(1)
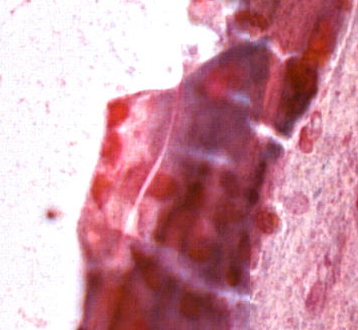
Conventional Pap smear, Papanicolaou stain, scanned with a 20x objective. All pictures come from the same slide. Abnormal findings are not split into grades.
Seen here: not suitable for evaluation.
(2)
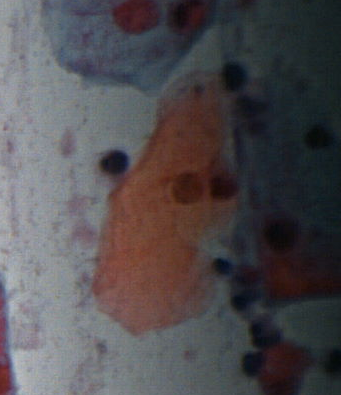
Classified as not suitable for evaluation.
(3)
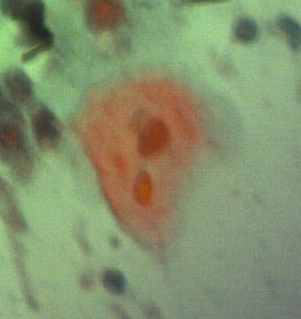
Seen here: not suitable for evaluation.
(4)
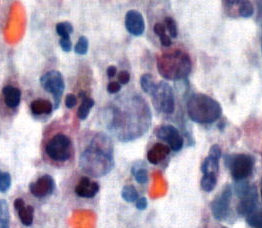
Read as not suitable for evaluation.
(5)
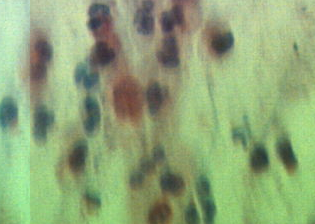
Not suitable for evaluation.
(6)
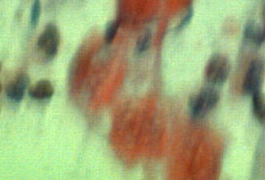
Read as not suitable for evaluation.
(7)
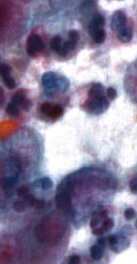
Classified as not suitable for evaluation.
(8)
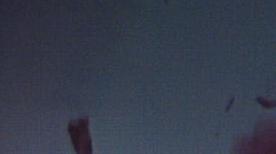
Not suitable for evaluation.